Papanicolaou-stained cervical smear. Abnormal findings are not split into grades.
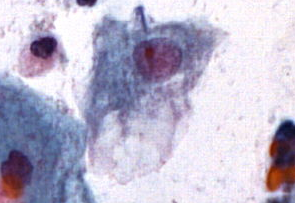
Screening result: abnormal cells (epithelial cell abnormality)